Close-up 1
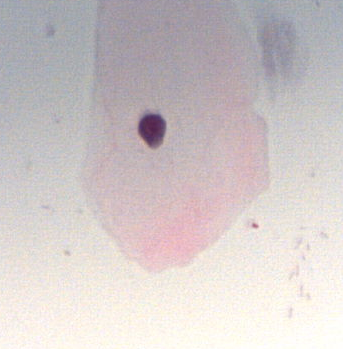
Cervical cytology (conventional smear), Papanicolaou stain.
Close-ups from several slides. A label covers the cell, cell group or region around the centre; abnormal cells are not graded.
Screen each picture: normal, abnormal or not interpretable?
Interpretation: normal cells (NILM).
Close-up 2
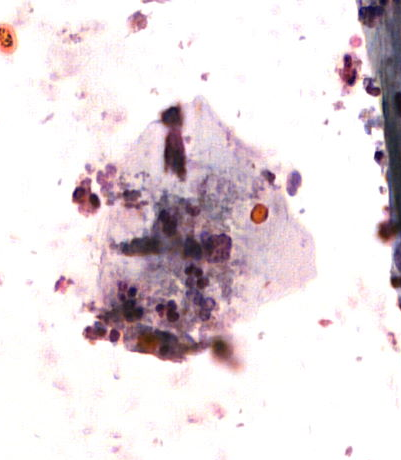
Normal cells (NILM).
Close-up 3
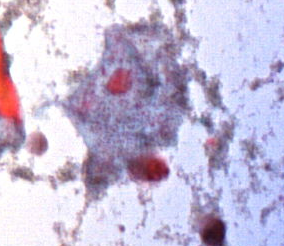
Interpretation: normal cells (NILM).
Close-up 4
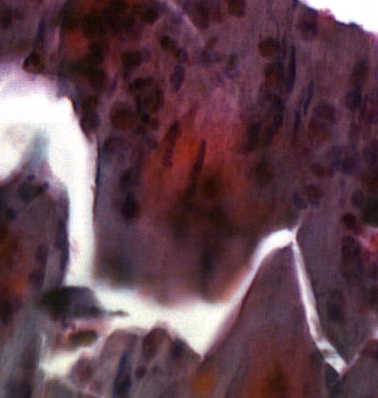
Unsuitable for assessment.
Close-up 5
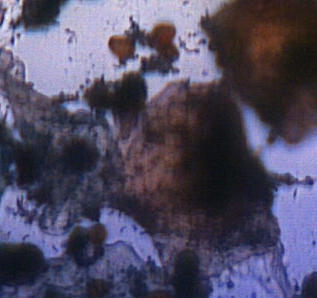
Unsuitable for assessment.